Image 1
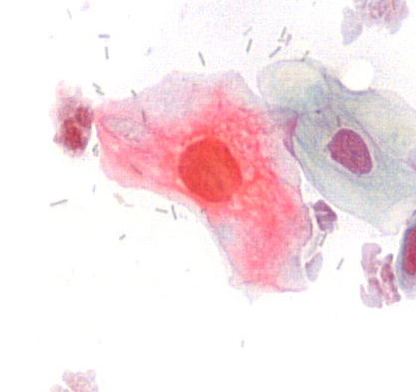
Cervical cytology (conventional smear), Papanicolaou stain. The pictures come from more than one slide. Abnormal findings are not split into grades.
Abnormal epithelial cells.
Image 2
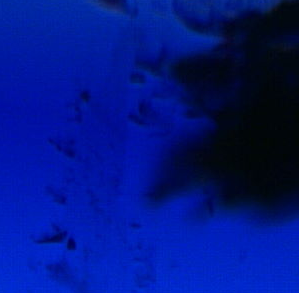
Not suitable for evaluation.
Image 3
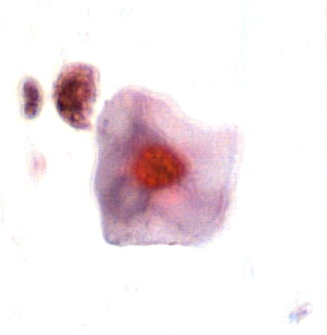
Not suitable for evaluation.
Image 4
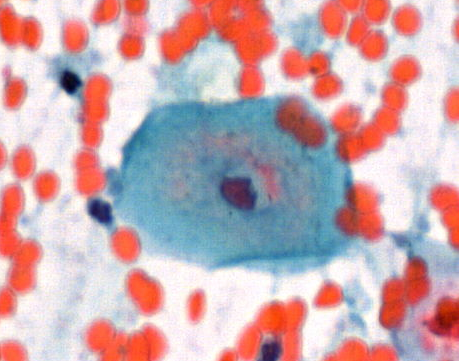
Classified as negative for intraepithelial lesion or malignancy (NILM).
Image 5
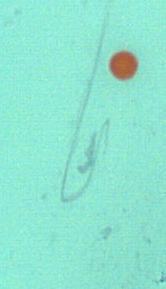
Interpretation: not suitable for evaluation.
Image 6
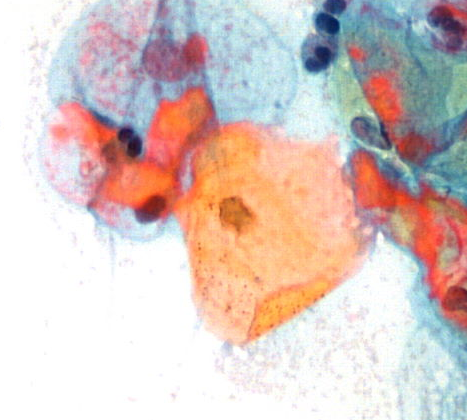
Interpretation: negative for intraepithelial lesion or malignancy (NILM).